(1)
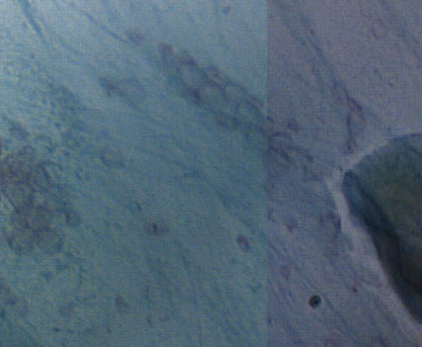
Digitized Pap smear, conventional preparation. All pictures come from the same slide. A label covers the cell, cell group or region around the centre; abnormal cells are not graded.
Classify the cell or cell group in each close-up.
Interpretation: unsuitable for assessment.
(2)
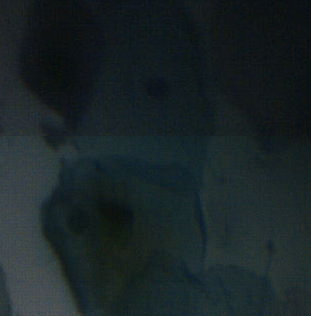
Read as unsuitable for assessment.
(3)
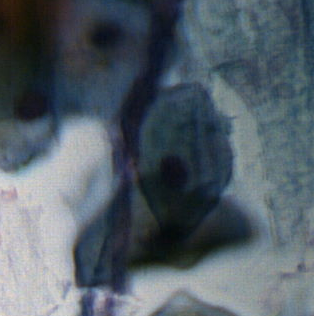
Read as unsuitable for assessment.
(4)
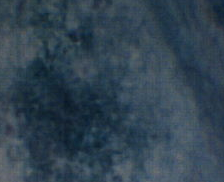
Read as unsuitable for assessment.
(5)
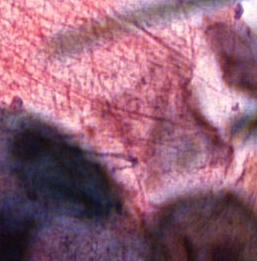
Classified as unsuitable for assessment.
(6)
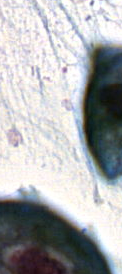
Seen here: unsuitable for assessment.
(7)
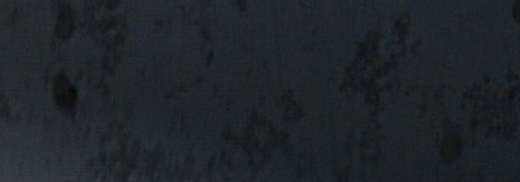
Read as unsuitable for assessment.
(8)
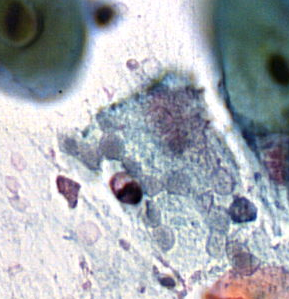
Interpretation: unsuitable for assessment.